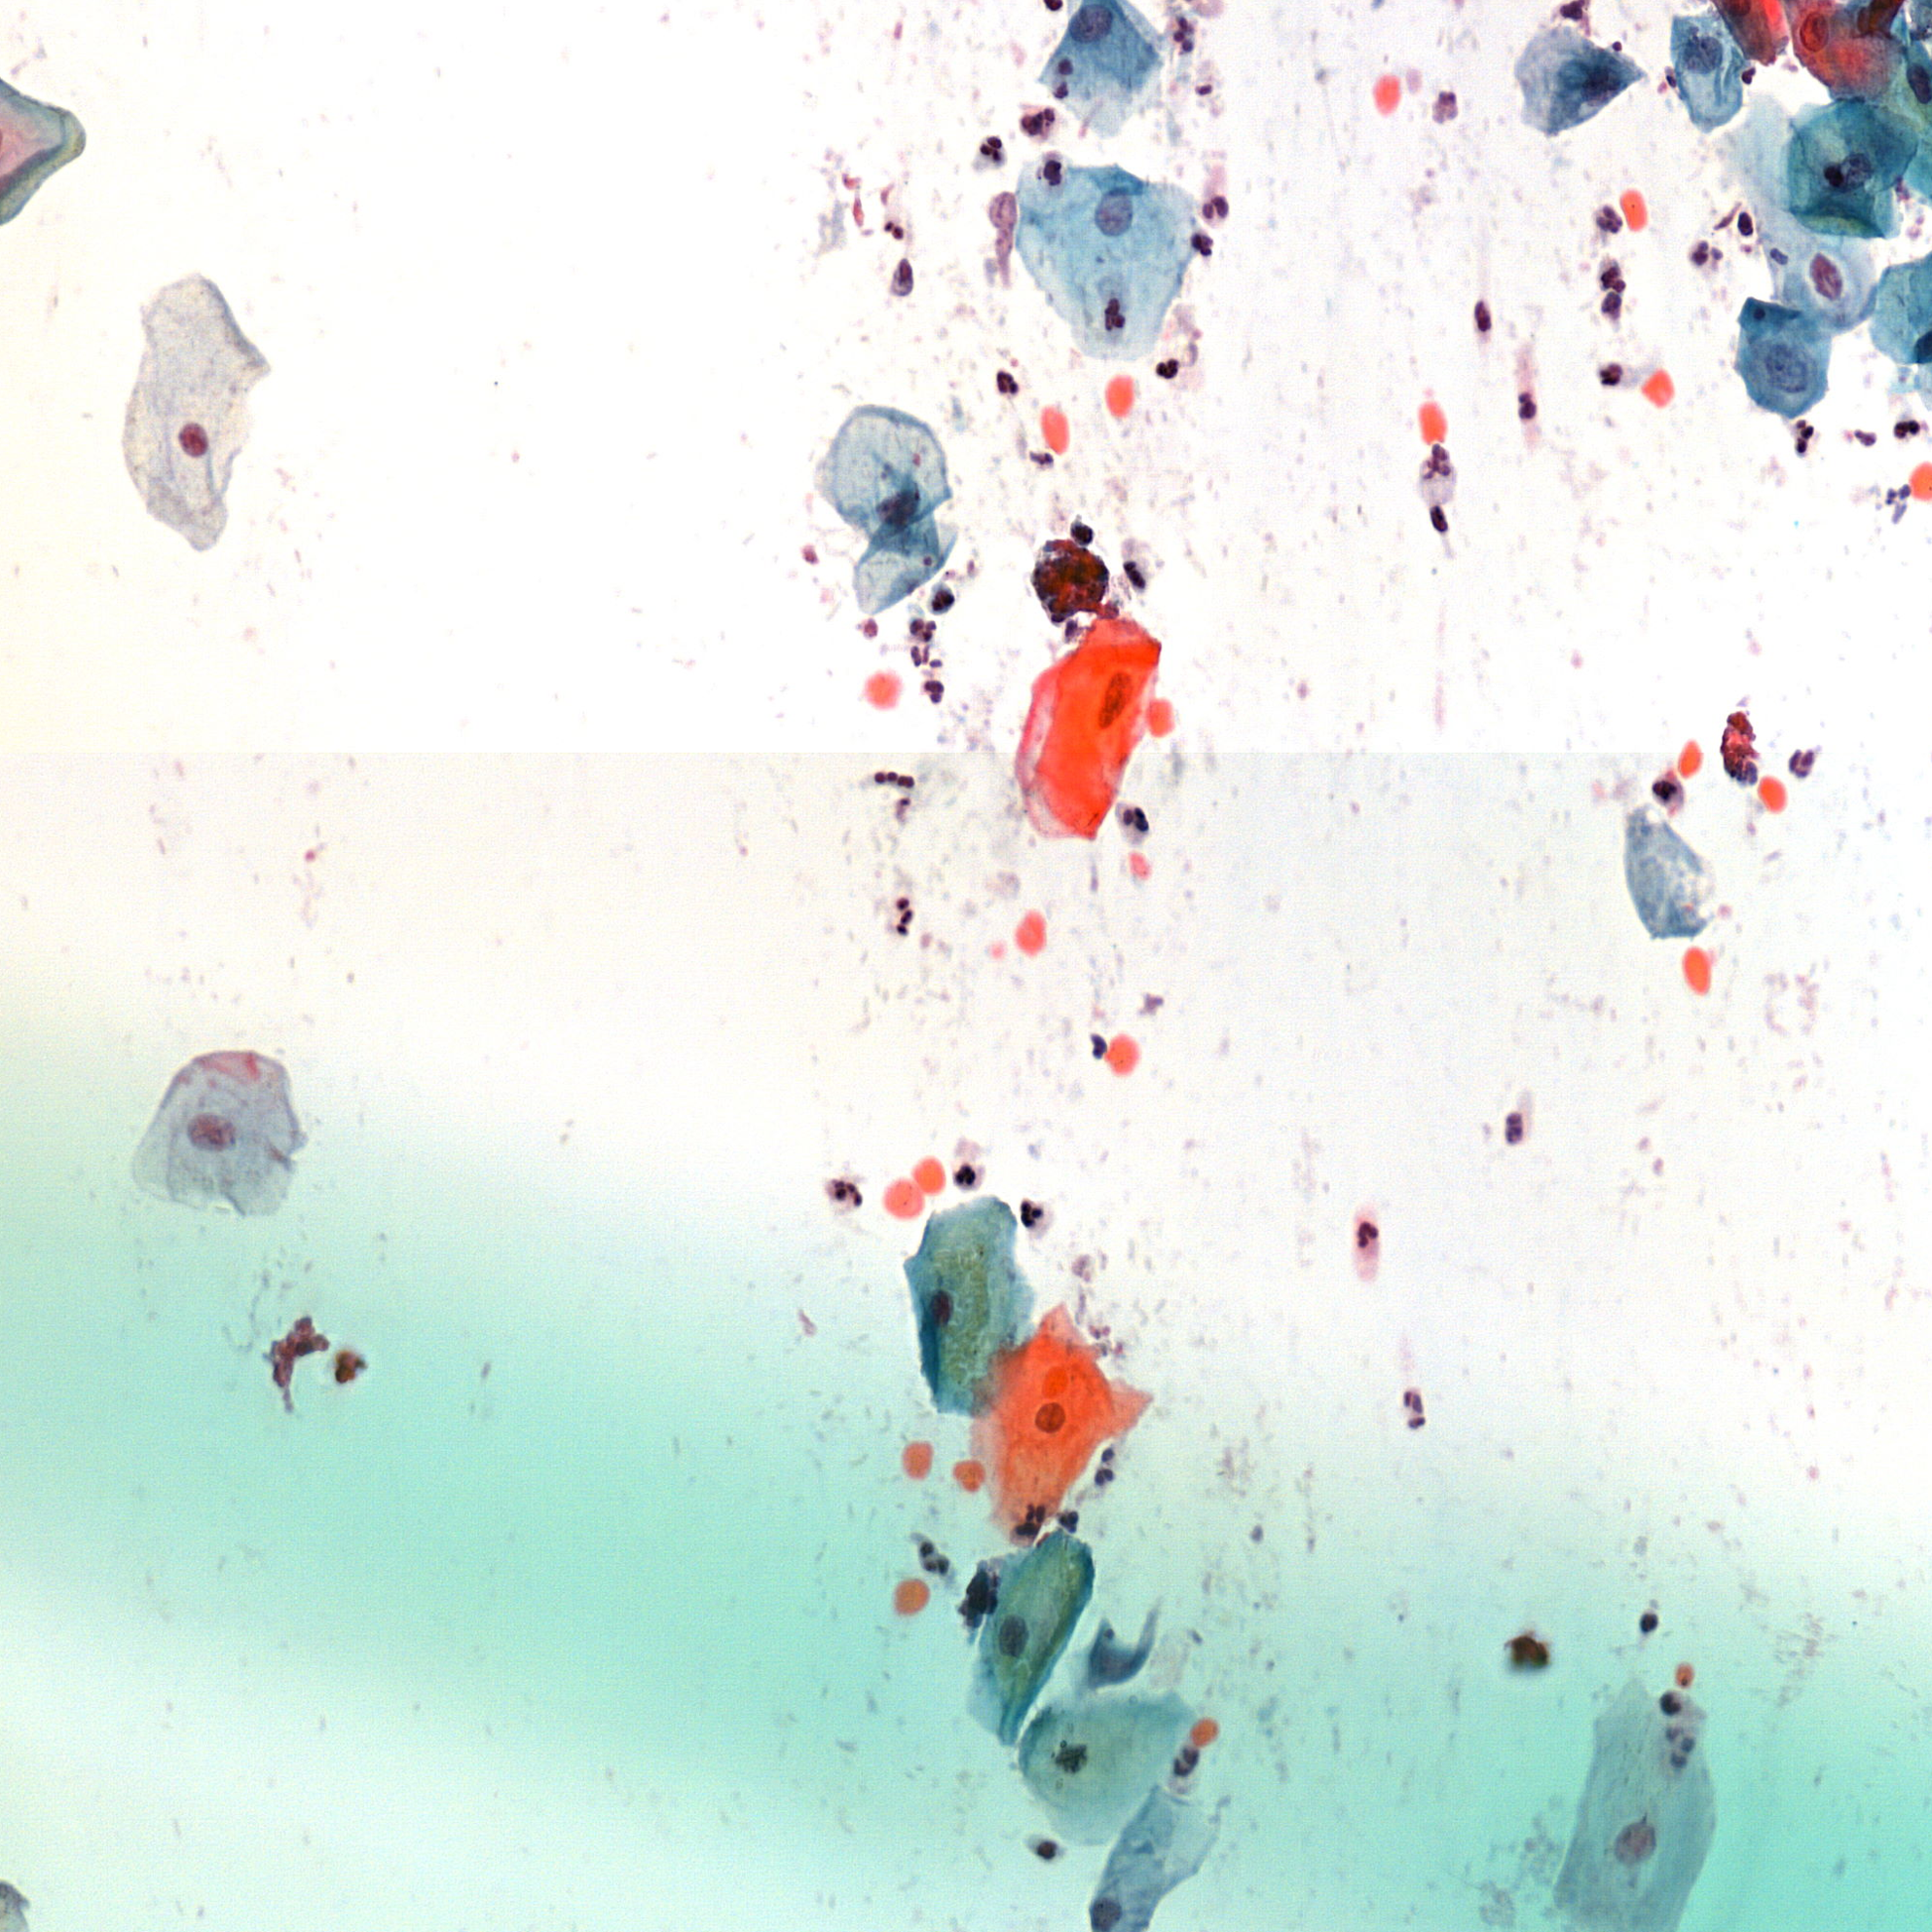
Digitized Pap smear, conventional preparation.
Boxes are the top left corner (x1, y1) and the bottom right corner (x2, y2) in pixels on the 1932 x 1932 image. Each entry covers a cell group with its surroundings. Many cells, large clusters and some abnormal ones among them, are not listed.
1. Abnormal cells (epithelial cell abnormality): x1=1780, y1=172, x2=1932, y2=454
2. Negative for intraepithelial lesion or malignancy (NILM): x1=817, y1=1109, x2=1126, y2=1505